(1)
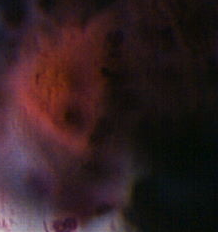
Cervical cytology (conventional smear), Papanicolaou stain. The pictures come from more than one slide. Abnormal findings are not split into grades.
Unsuitable for assessment.
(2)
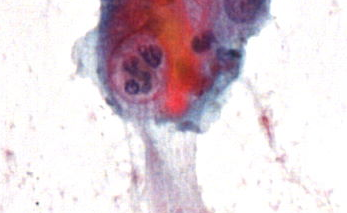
Read as unsuitable for assessment.
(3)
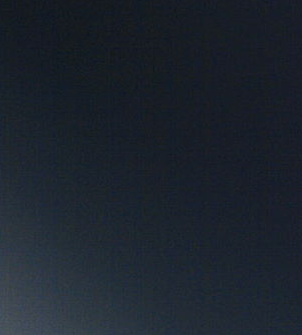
Classified as unsuitable for assessment.
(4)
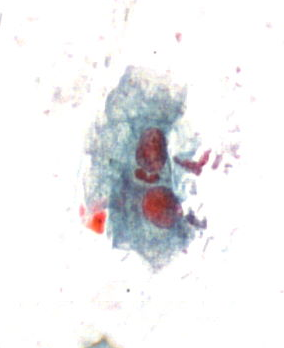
Read as normal cells (NILM).